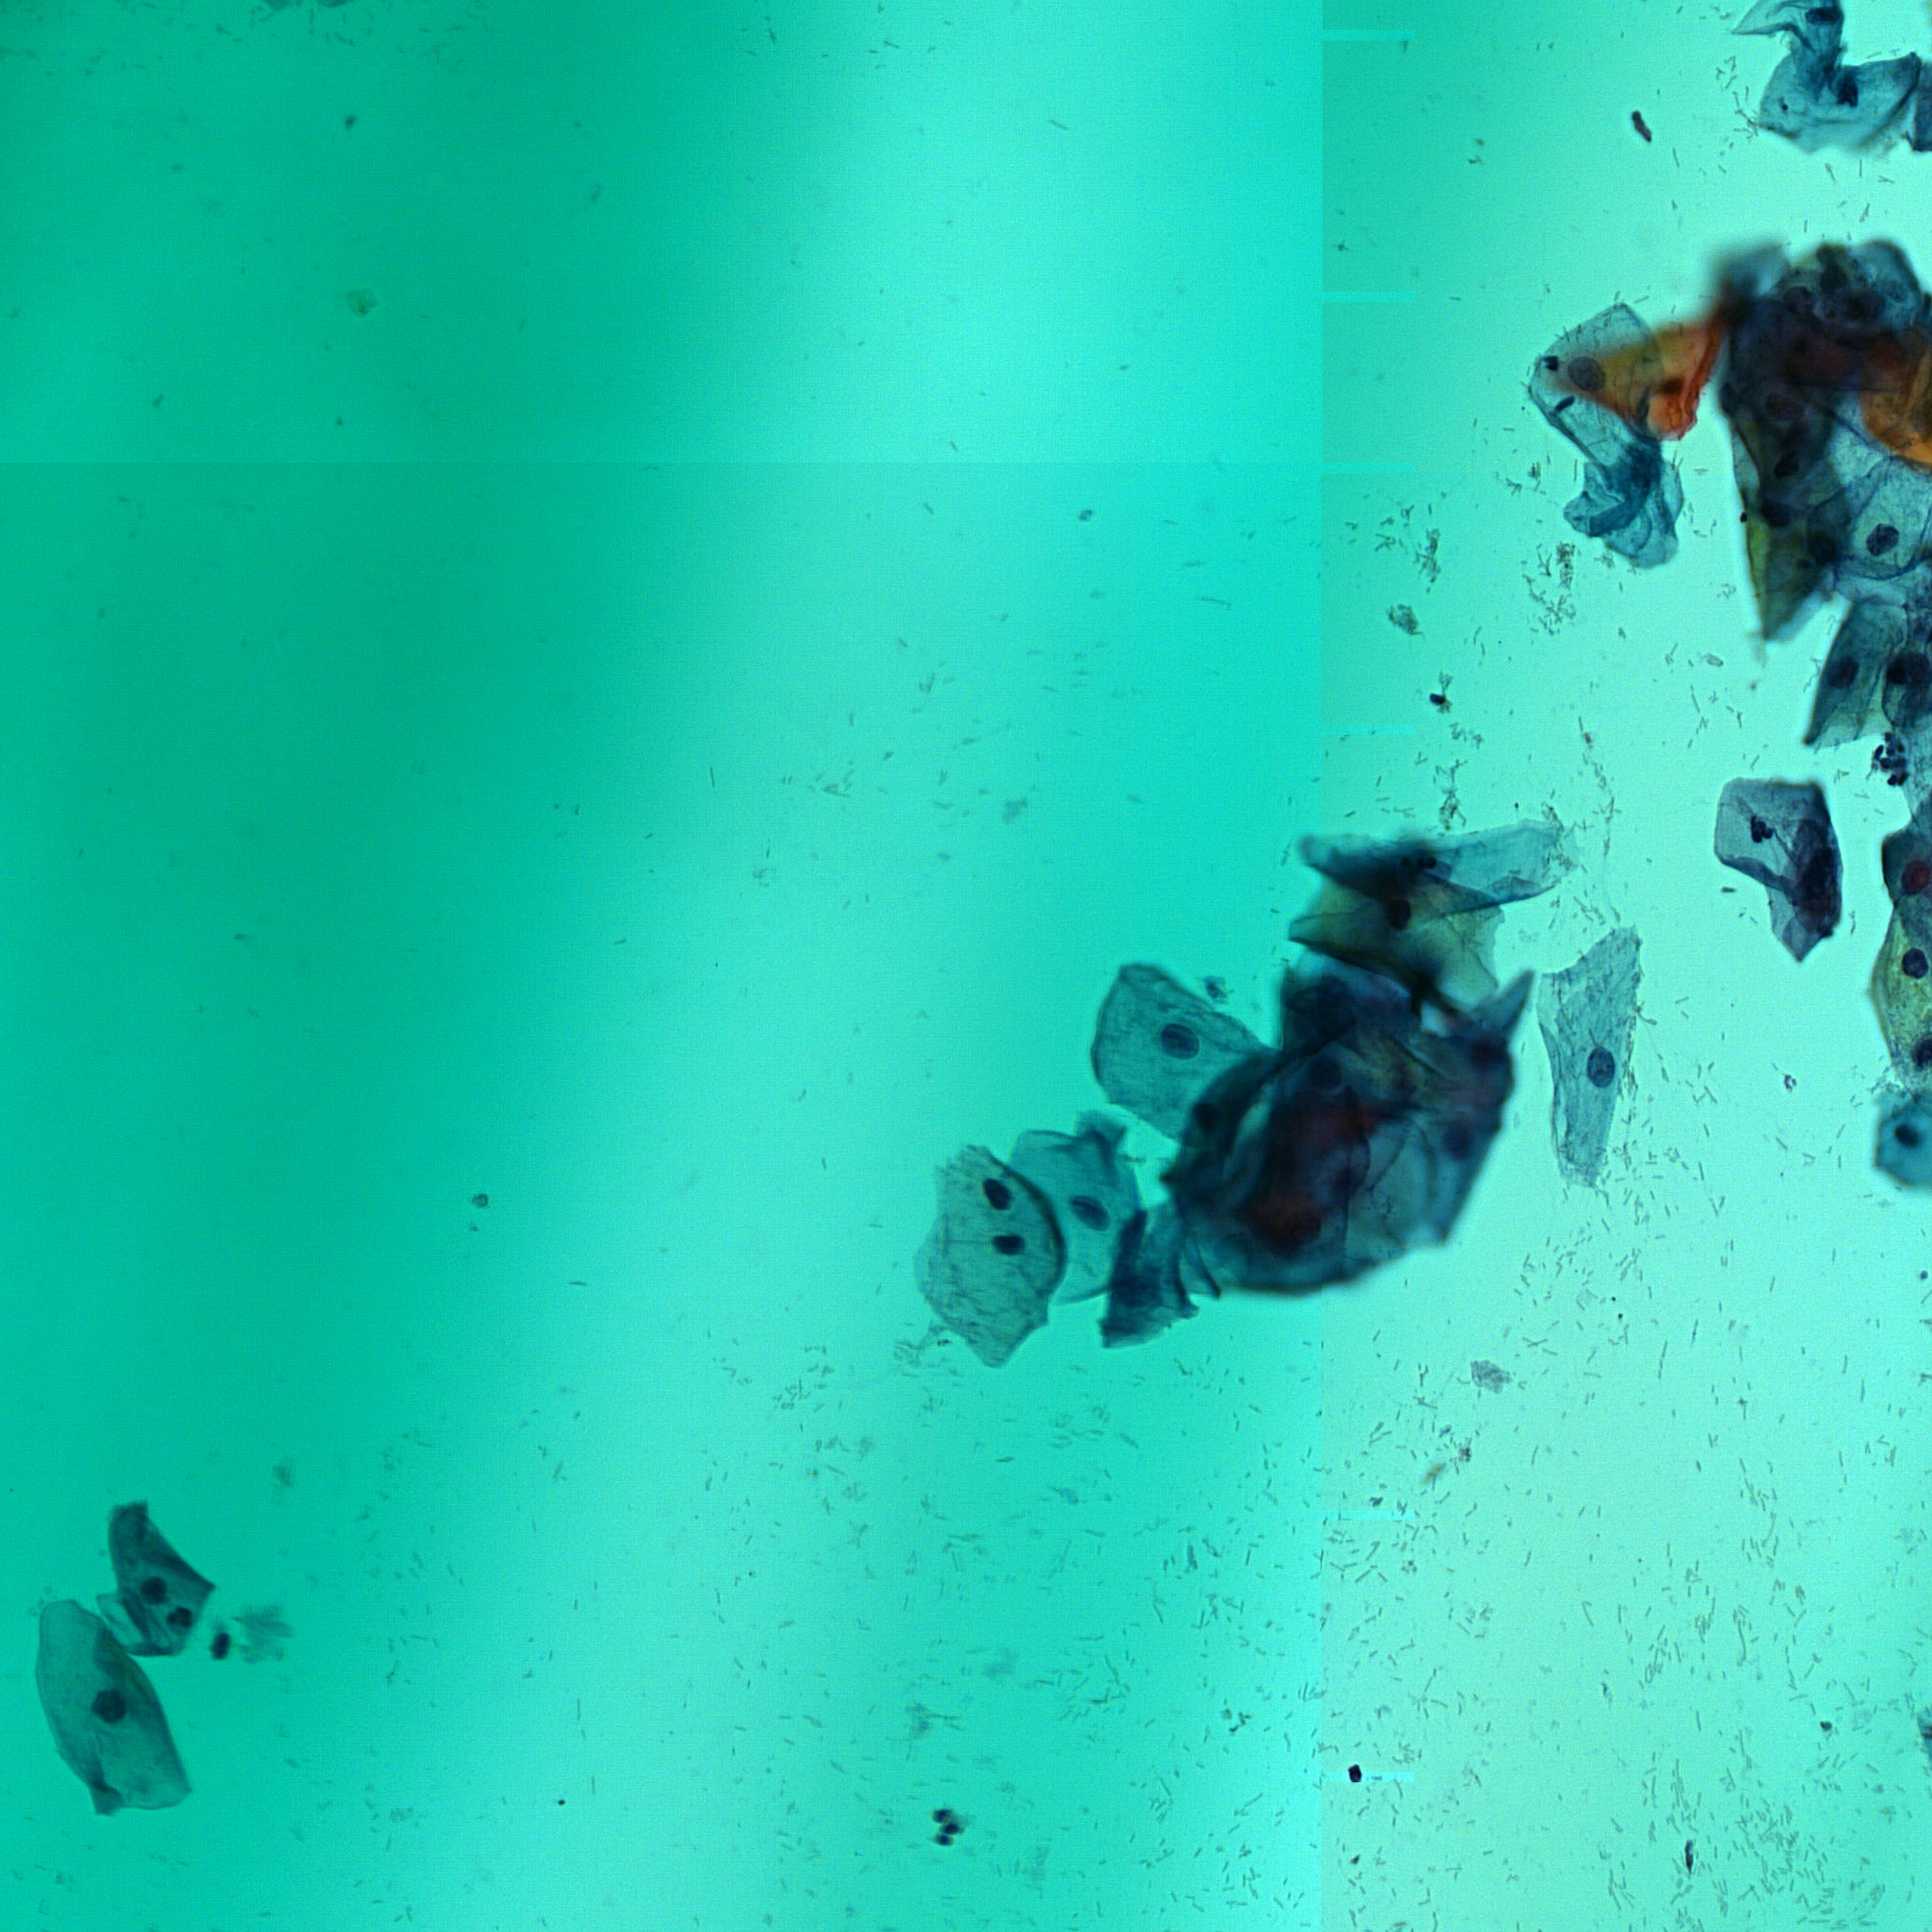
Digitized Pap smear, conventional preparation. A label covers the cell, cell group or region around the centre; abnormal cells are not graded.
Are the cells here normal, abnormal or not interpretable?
Read as not interpretable.